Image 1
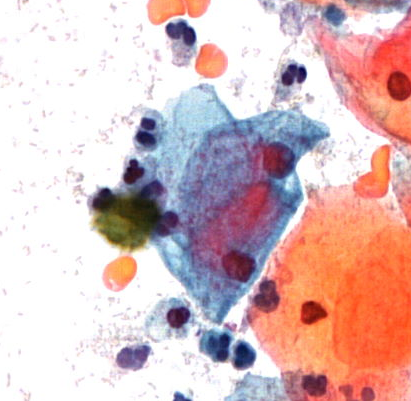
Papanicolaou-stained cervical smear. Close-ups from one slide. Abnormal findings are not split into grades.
Read as no epithelial abnormality (NILM).
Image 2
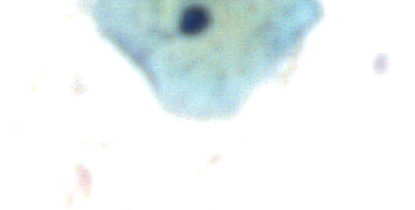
Seen here: unsuitable for assessment.
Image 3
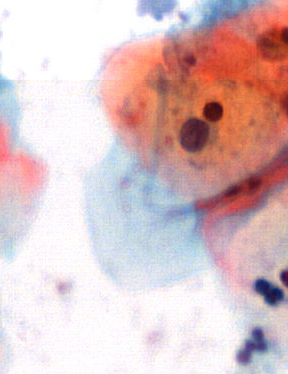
Interpretation: no epithelial abnormality (NILM).
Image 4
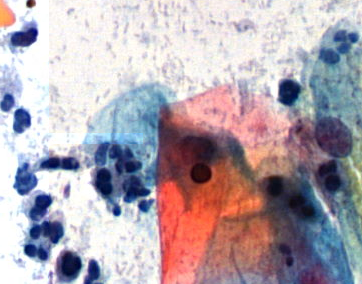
Read as no epithelial abnormality (NILM).
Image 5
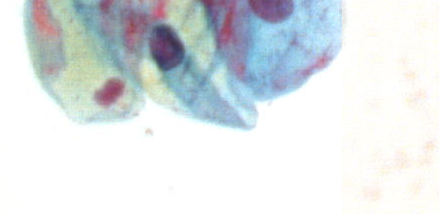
Unsuitable for assessment.